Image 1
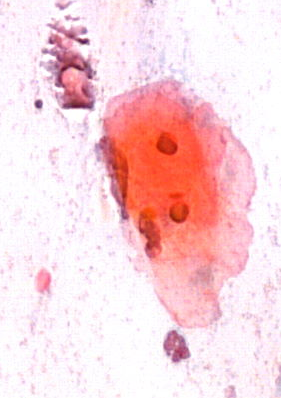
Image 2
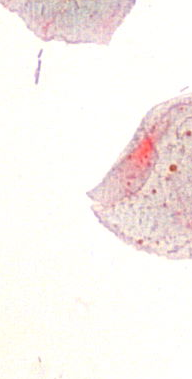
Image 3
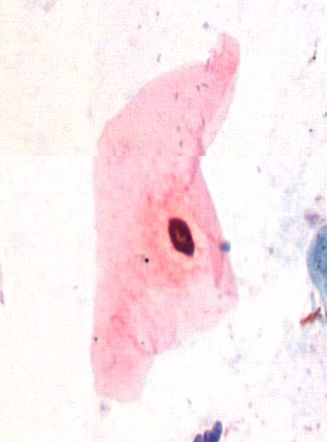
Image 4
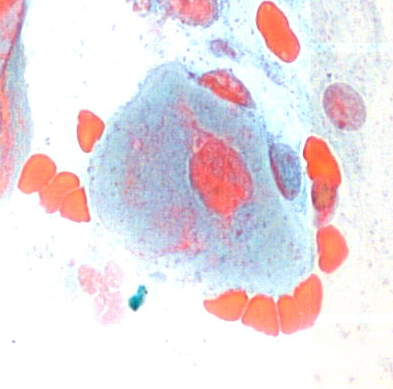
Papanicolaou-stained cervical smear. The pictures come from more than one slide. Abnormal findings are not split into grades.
Image 1: normal, NILM
Image 2: not interpretable
Image 3: normal, NILM
Image 4: not interpretable